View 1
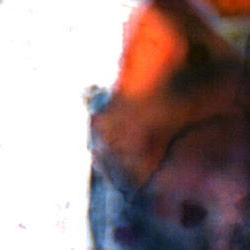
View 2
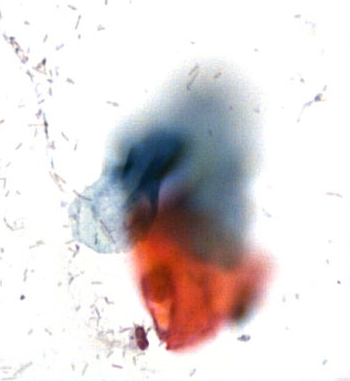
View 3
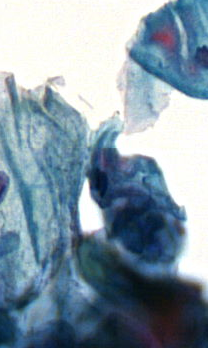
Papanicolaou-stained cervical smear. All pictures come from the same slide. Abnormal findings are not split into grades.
View 1: not interpretable
View 2: not interpretable
View 3: not interpretable